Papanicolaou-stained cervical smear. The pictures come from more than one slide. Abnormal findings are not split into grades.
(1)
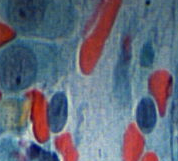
Not suitable for evaluation.
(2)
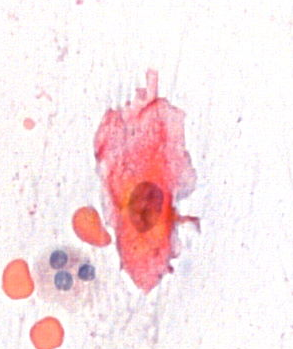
Abnormal epithelial cells.
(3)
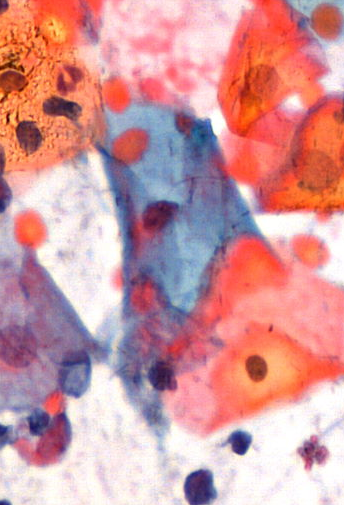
Seen here: negative for intraepithelial lesion or malignancy (NILM).
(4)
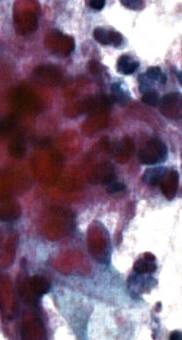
Interpretation: abnormal epithelial cells.
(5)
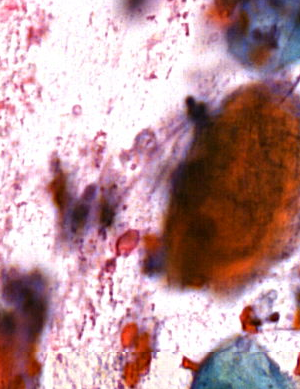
Classified as not suitable for evaluation.